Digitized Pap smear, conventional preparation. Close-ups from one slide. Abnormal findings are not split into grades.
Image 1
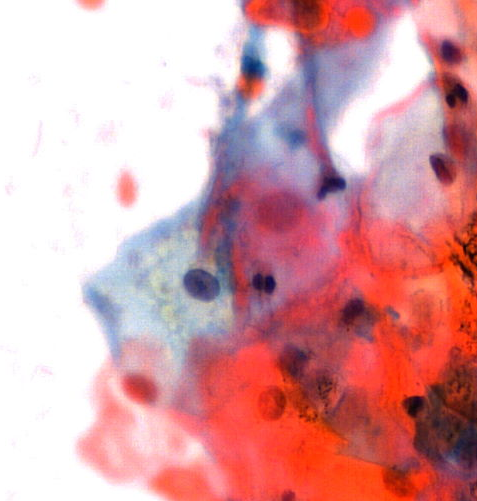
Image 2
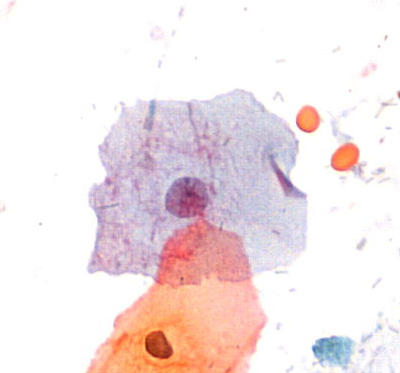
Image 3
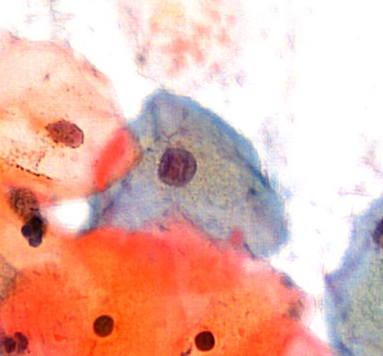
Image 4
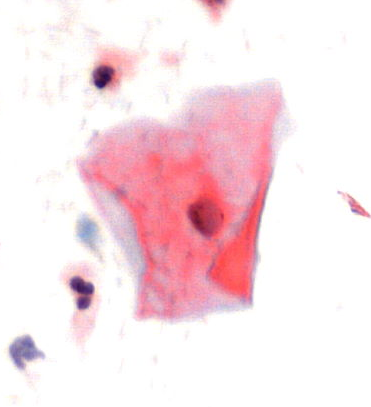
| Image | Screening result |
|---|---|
| 1 | no epithelial abnormality (NILM) |
| 2 | no epithelial abnormality (NILM) |
| 3 | no epithelial abnormality (NILM) |
| 4 | no epithelial abnormality (NILM) |